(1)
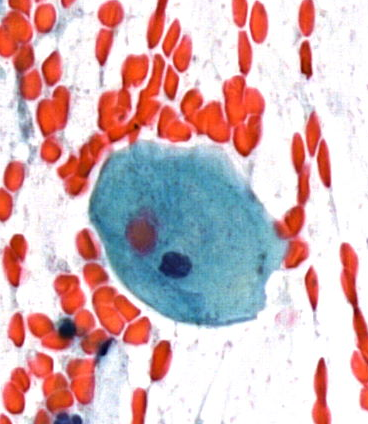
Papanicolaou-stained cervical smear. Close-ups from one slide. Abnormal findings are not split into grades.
Classified as normal, NILM.
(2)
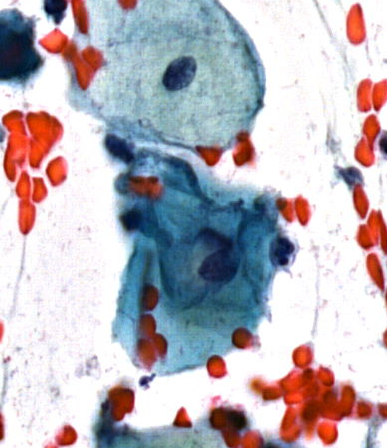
Read as normal, NILM.
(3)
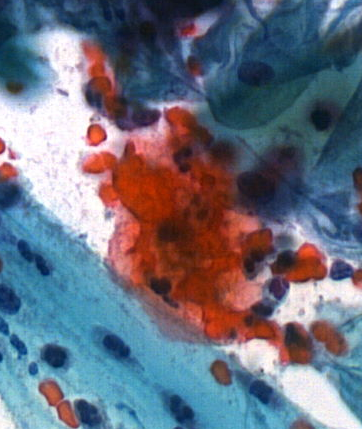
Classified as normal, NILM.
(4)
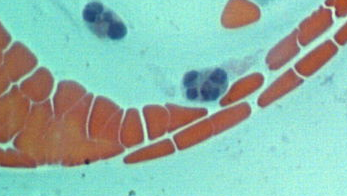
Read as unsuitable for assessment.
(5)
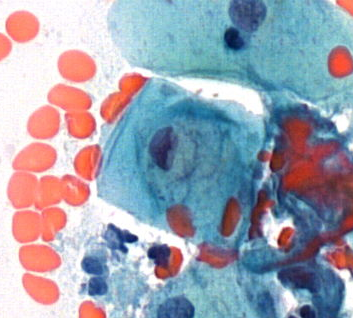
Normal, NILM.
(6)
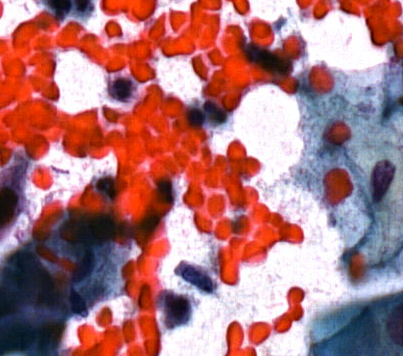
Read as normal, NILM.
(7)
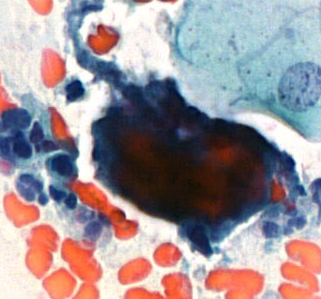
Normal, NILM.
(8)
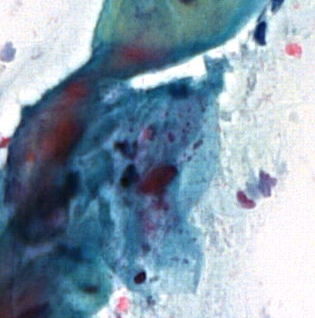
Read as normal, NILM.